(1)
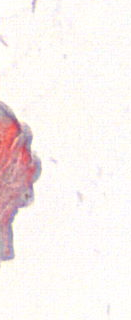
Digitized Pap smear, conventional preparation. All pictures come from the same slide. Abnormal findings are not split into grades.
Screening result: not interpretable
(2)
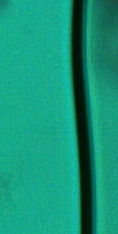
Screening result: not interpretable
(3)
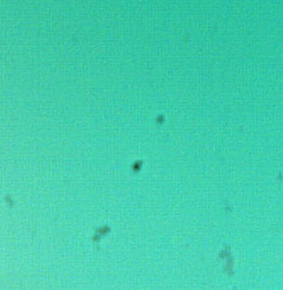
Screening result: not interpretable
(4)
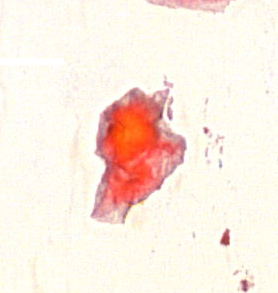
Screening result: not interpretable
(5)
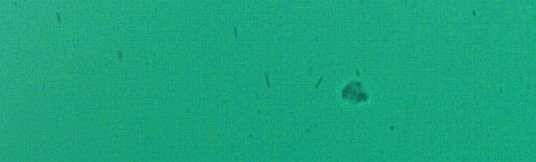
Screening result: not interpretable
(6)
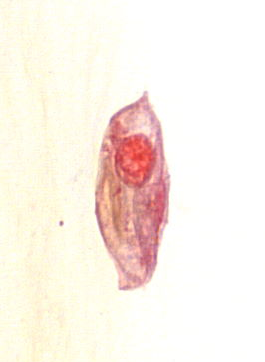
Screening result: abnormal cells (epithelial cell abnormality)